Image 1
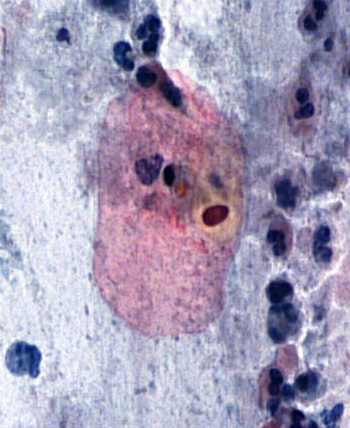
Cervical cytology (conventional smear), Papanicolaou stain.
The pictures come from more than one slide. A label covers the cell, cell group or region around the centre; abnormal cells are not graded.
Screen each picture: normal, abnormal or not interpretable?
Classified as negative for intraepithelial lesion or malignancy (NILM).
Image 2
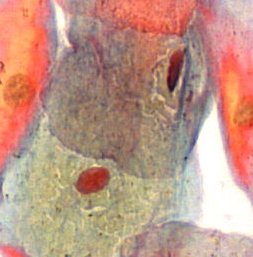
Interpretation: not suitable for evaluation.
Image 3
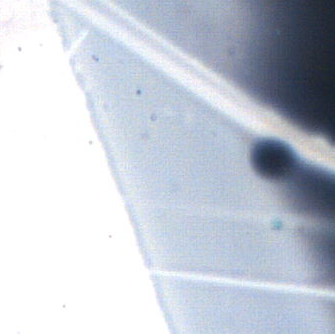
Interpretation: not suitable for evaluation.
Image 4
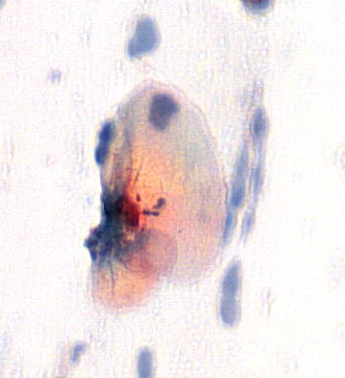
Classified as not suitable for evaluation.